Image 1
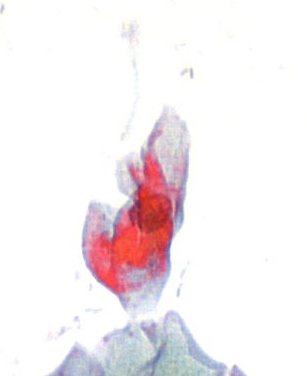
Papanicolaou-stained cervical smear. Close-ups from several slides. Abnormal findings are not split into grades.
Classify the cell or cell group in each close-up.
Abnormal epithelial cells.
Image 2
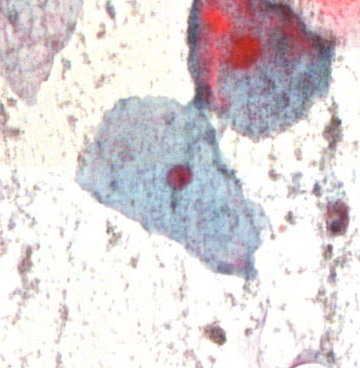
Interpretation: no epithelial abnormality (NILM).
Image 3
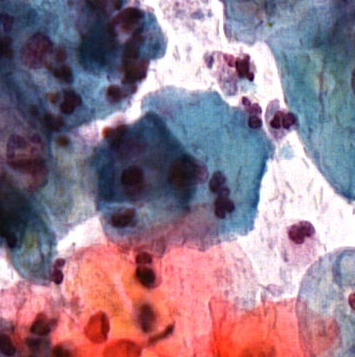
Classified as no epithelial abnormality (NILM).
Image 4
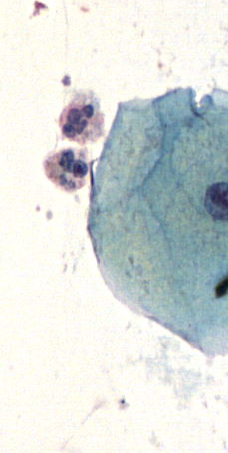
Read as not interpretable.
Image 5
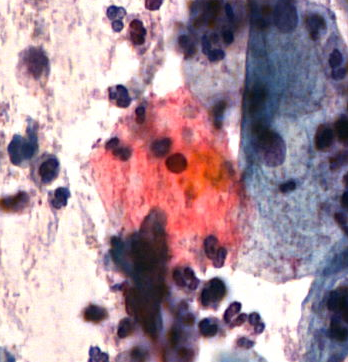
Read as no epithelial abnormality (NILM).